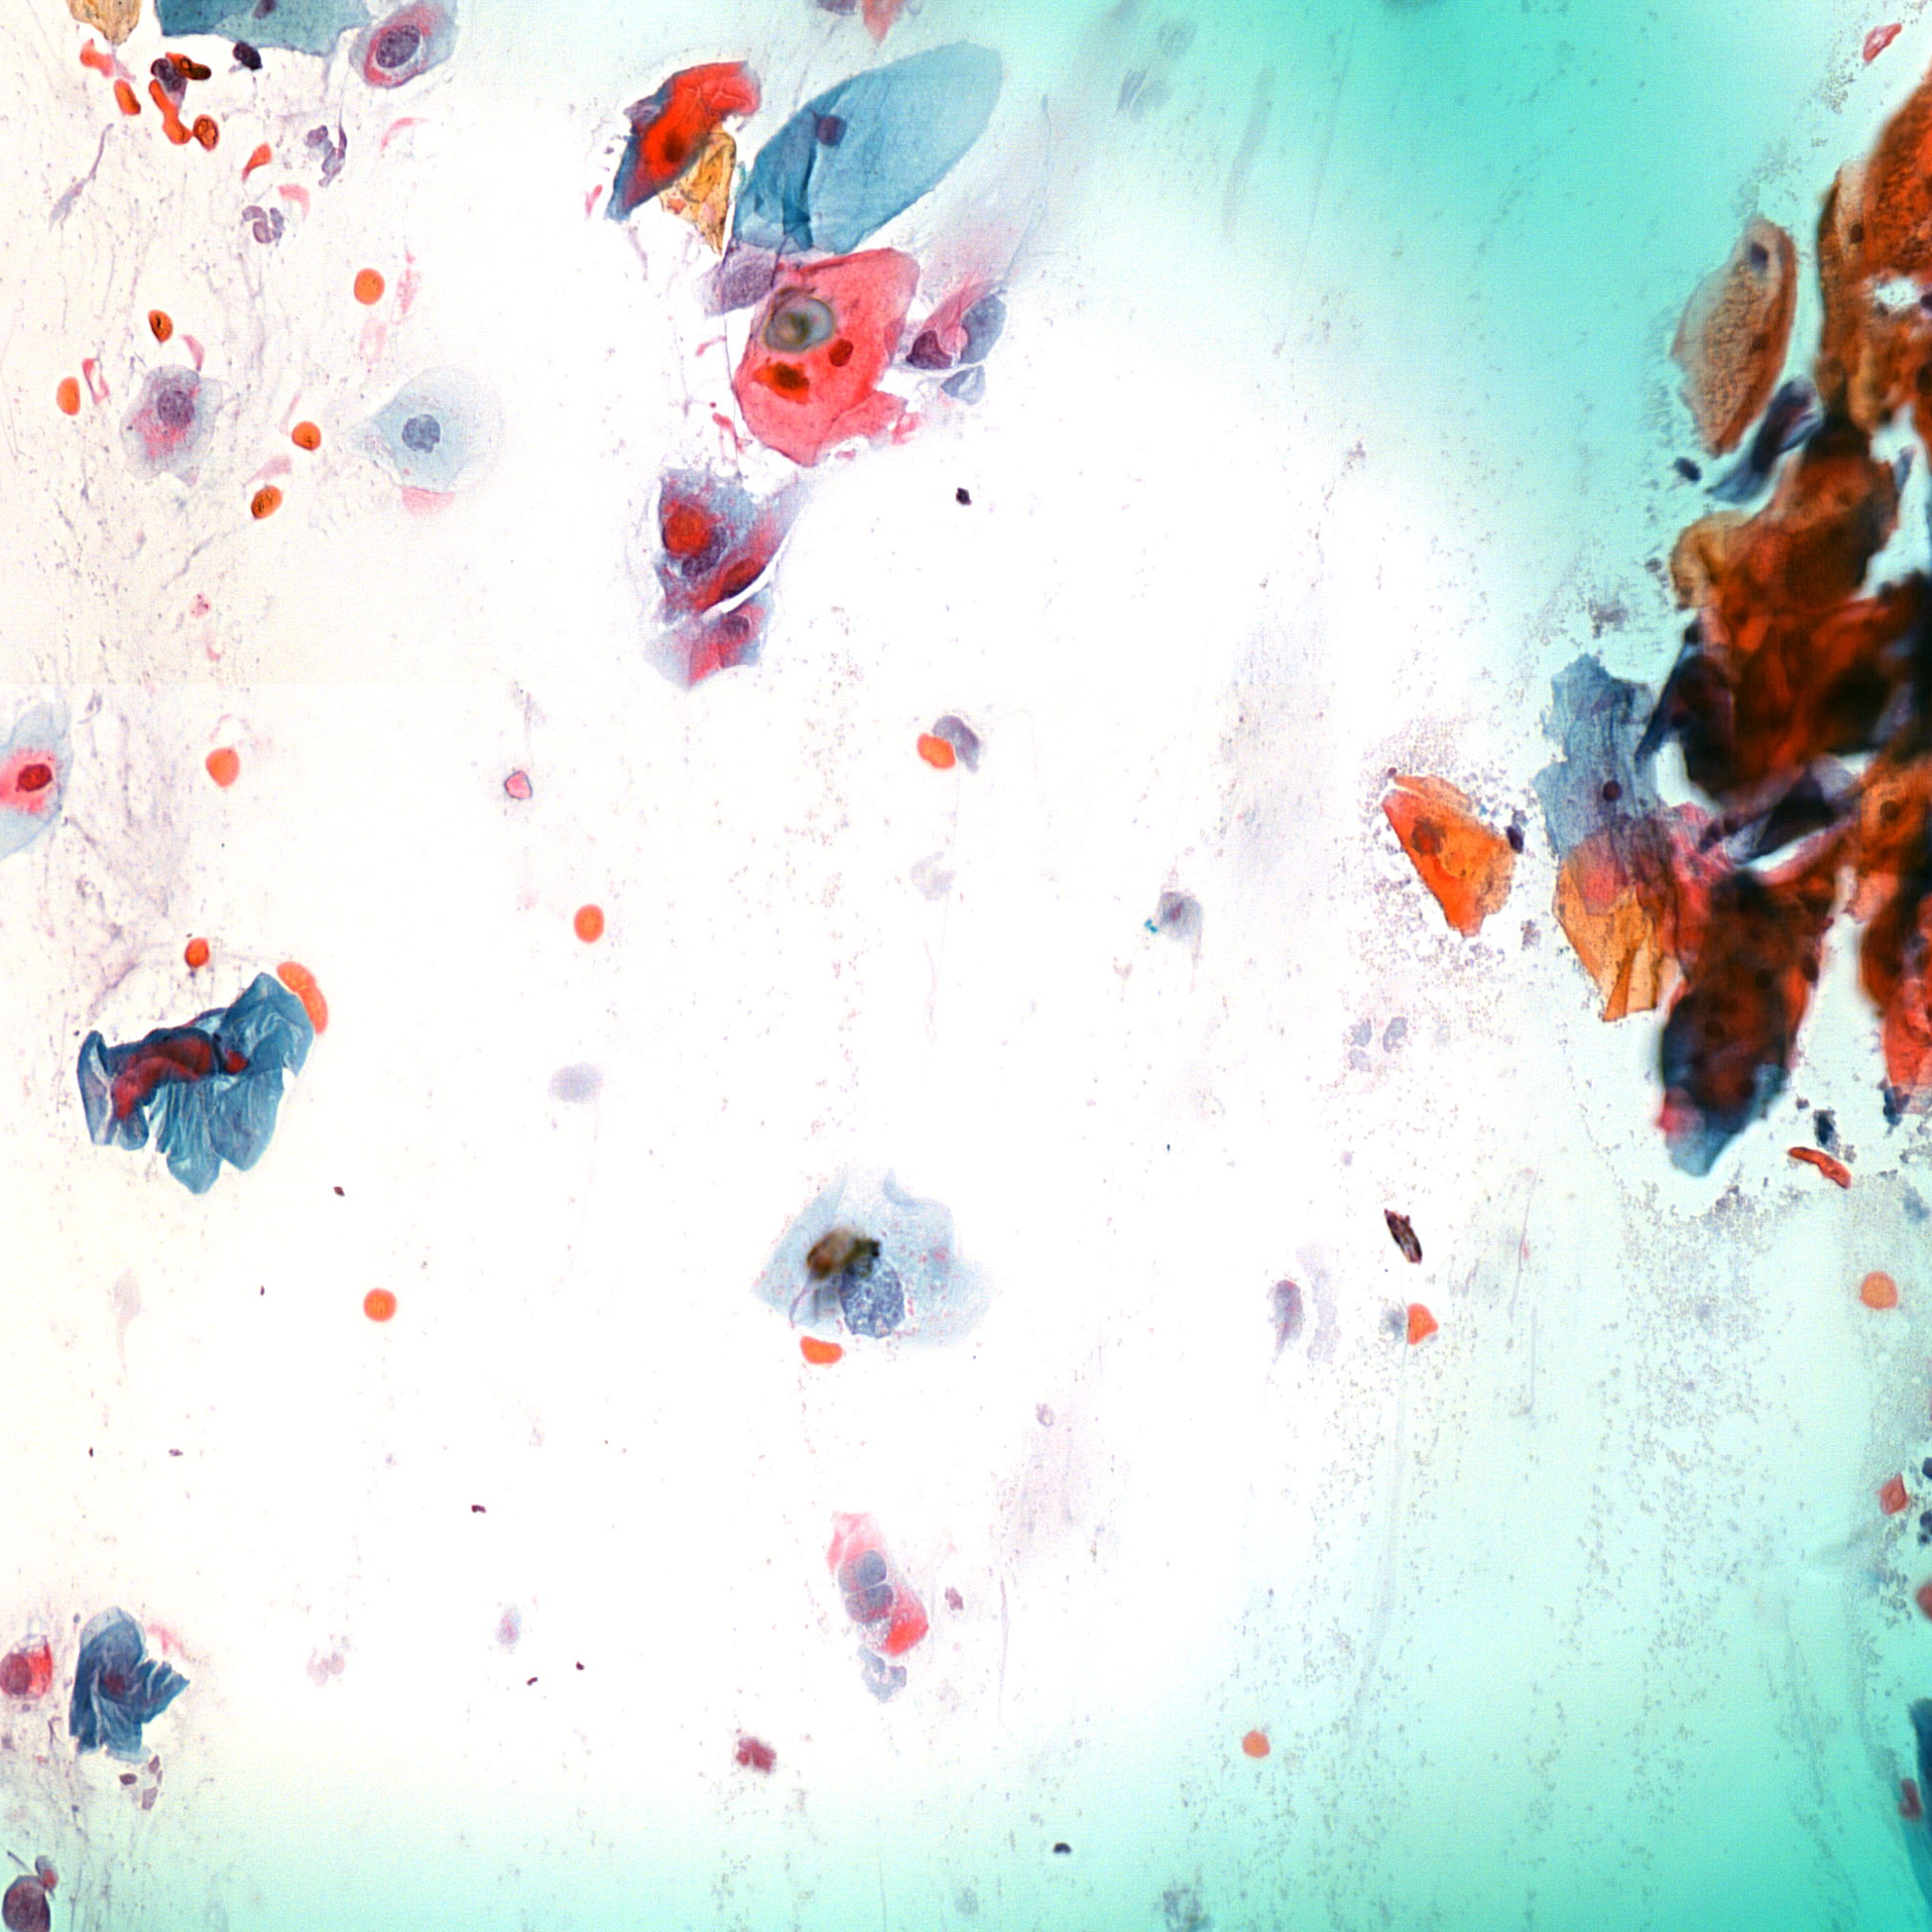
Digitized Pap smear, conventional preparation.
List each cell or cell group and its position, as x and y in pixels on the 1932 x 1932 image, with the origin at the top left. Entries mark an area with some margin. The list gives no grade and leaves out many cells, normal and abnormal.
1. Abnormal epithelial cells: x=262, y=22
2. Normal, NILM: x=866, y=181
3. Normal, NILM: x=1616, y=775
4. Not interpretable: x=1727, y=1082